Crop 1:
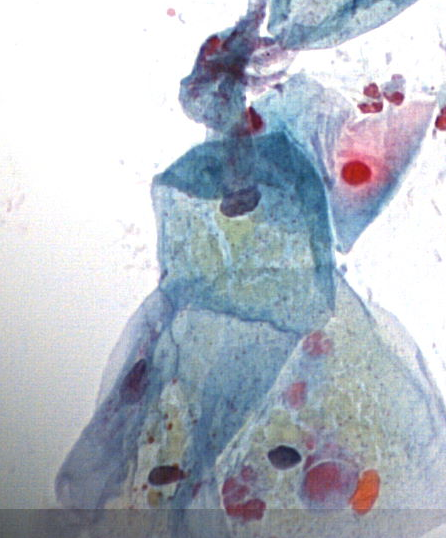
Digitized Pap smear, conventional preparation.
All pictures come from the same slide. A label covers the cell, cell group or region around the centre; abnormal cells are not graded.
Seen here: no epithelial abnormality (NILM).
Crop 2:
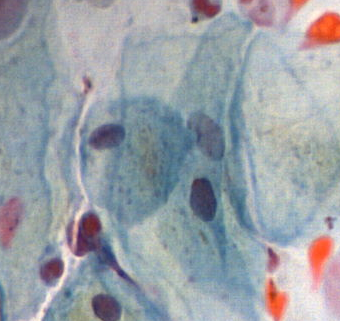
Seen here: no epithelial abnormality (NILM).
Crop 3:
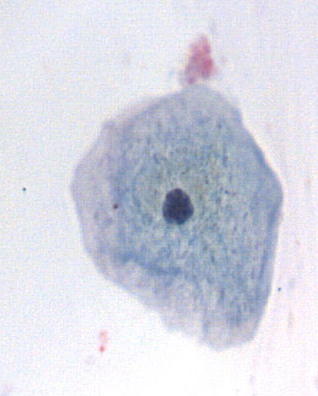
Read as no epithelial abnormality (NILM).
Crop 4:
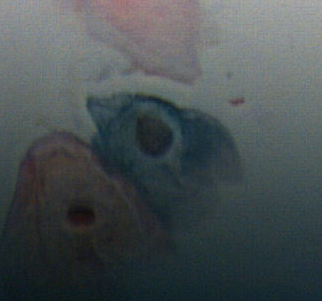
Classified as epithelial cell abnormality.